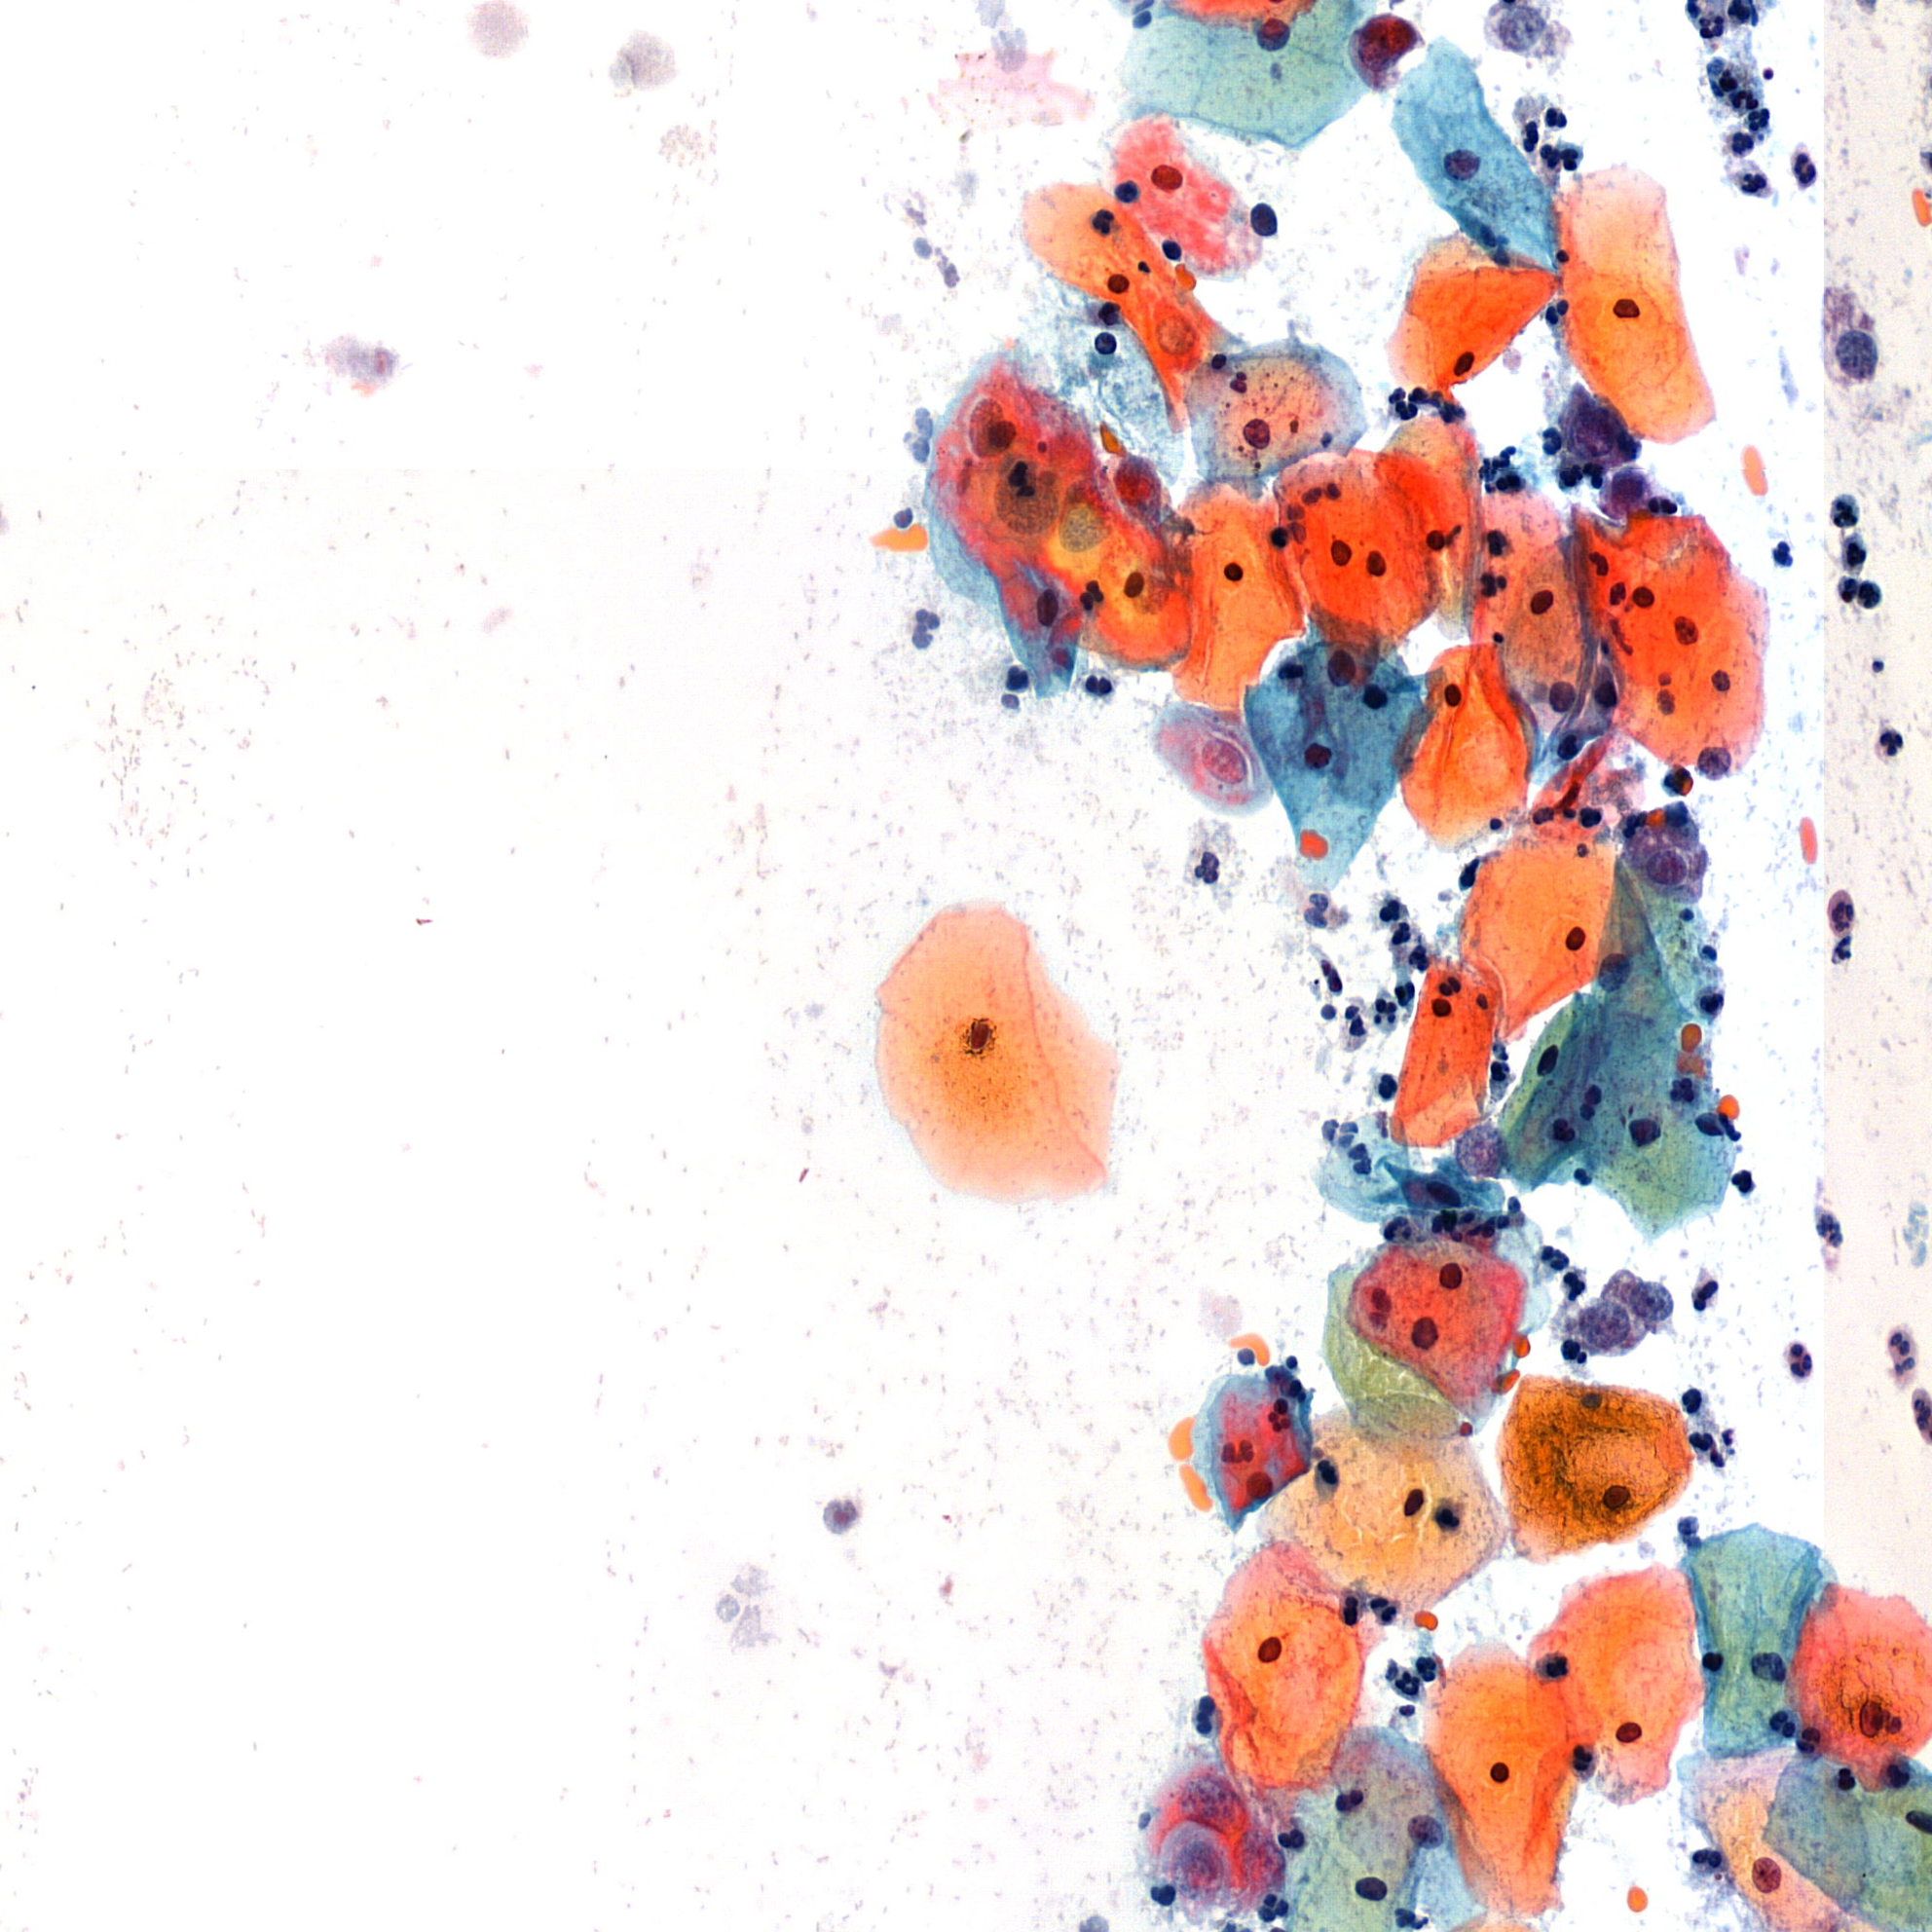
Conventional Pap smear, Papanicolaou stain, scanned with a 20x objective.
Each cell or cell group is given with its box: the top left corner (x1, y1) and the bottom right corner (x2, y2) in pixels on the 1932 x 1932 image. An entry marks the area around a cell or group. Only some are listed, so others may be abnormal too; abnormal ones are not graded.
No epithelial abnormality (NILM): x1=1418, y1=538, x2=1636, y2=763; x1=1225, y1=1641, x2=1581, y2=1931; x1=1679, y1=1656, x2=1932, y2=1932
Not interpretable: x1=1061, y1=1675, x2=1405, y2=1932